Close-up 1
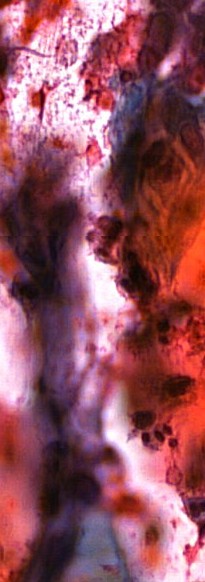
Conventional Pap smear, Papanicolaou stain, scanned with a 20x objective.
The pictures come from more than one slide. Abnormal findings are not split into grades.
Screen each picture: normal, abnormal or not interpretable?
Interpretation: unsuitable for assessment.
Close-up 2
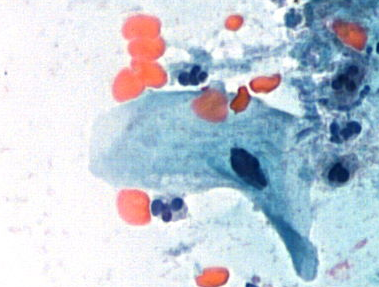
Seen here: abnormal epithelial cells.
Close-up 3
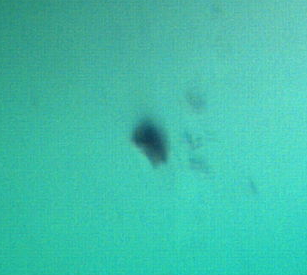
Seen here: unsuitable for assessment.
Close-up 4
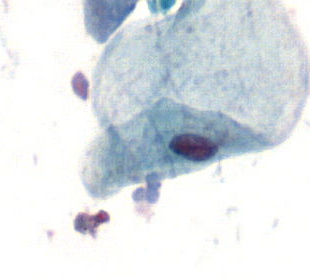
Interpretation: normal cells (NILM).
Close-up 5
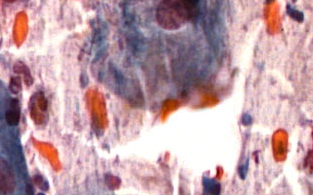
Seen here: unsuitable for assessment.